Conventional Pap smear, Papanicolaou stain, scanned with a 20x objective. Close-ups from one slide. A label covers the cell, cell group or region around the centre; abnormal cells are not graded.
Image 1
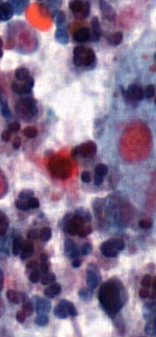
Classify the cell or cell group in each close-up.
Interpretation: not interpretable.
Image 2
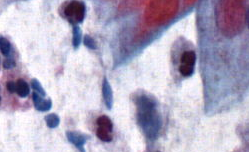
Seen here: not interpretable.
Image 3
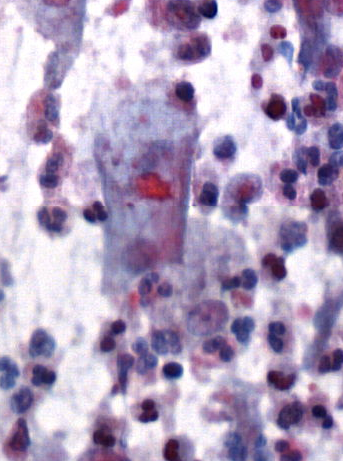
Not interpretable.
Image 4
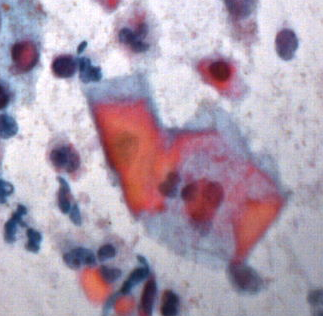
Interpretation: not interpretable.
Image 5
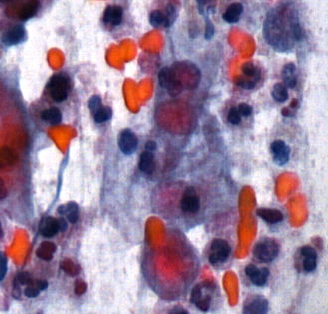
Seen here: normal cells (NILM).